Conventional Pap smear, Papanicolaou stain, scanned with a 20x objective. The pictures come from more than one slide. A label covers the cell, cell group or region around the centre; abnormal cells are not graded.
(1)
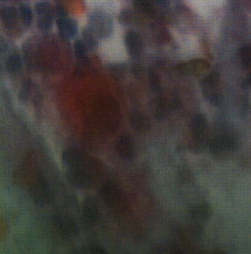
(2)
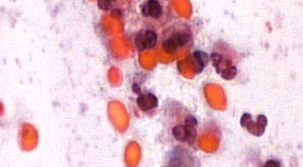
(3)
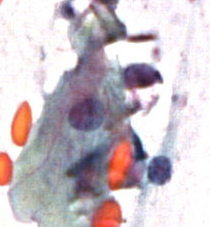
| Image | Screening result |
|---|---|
| 1 | unsuitable for assessment |
| 2 | unsuitable for assessment |
| 3 | normal, NILM |